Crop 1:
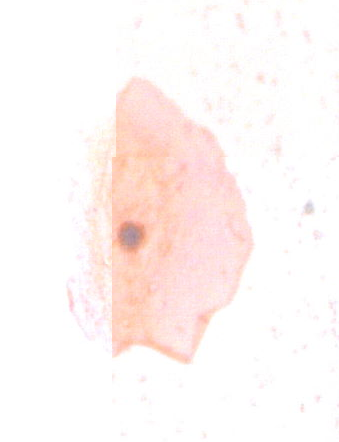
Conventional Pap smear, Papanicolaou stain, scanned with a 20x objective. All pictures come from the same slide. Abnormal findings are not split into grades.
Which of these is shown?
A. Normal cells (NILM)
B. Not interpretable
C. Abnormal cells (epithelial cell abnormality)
A. Normal cells (NILM)
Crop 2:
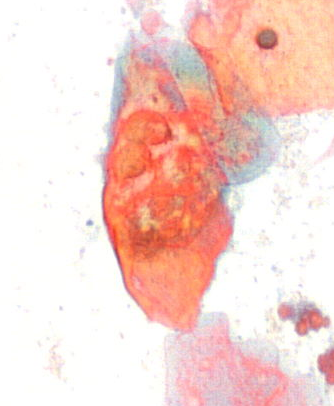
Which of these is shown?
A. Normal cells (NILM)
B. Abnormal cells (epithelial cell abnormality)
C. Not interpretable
C. Not interpretable